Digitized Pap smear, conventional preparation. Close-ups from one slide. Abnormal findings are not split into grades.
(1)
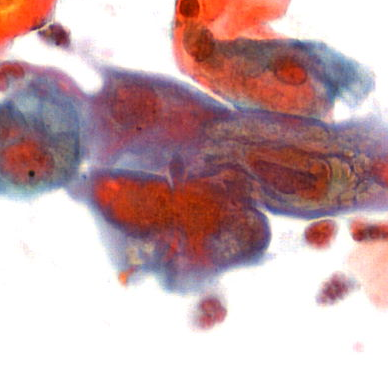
Screening result: abnormal cells (epithelial cell abnormality)
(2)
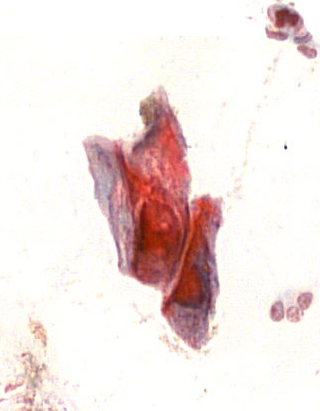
Screening result: abnormal cells (epithelial cell abnormality)
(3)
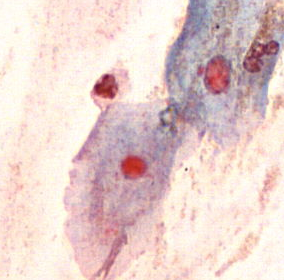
Screening result: negative for intraepithelial lesion or malignancy (NILM)
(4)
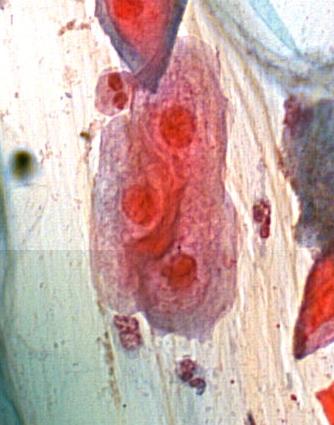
Screening result: abnormal cells (epithelial cell abnormality)
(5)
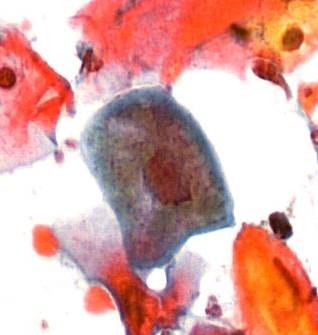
Screening result: abnormal cells (epithelial cell abnormality)